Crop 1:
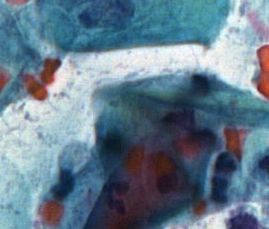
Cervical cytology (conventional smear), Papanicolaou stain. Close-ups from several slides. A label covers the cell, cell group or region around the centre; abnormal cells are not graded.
{"screening_result": "not interpretable"}
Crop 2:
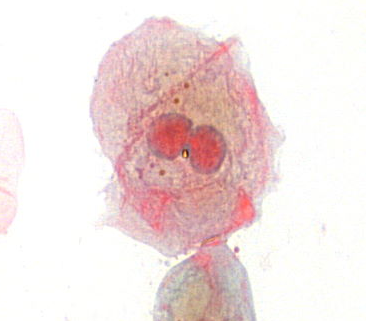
{"screening_result": "abnormal cells (epithelial cell abnormality)"}
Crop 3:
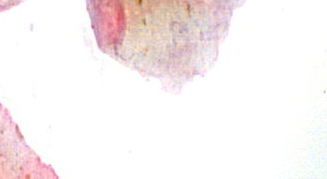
{"screening_result": "not interpretable"}
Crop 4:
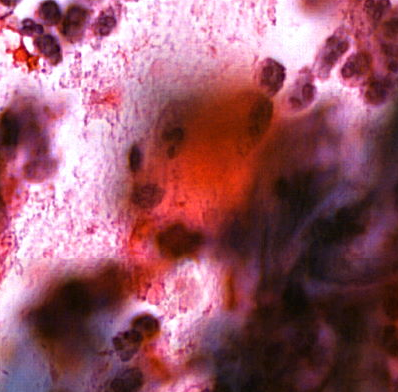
{"screening_result": "not interpretable"}